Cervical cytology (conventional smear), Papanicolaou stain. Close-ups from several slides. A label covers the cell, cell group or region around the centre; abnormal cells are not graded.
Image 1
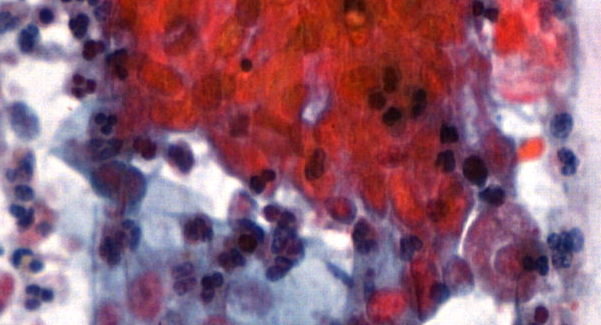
Classified as abnormal epithelial cells.
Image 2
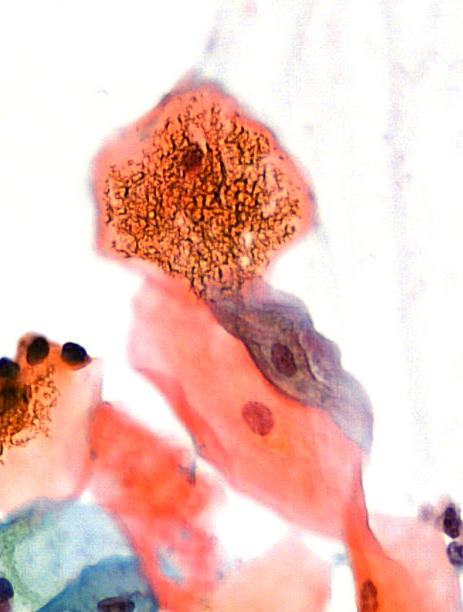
Classified as normal, NILM.
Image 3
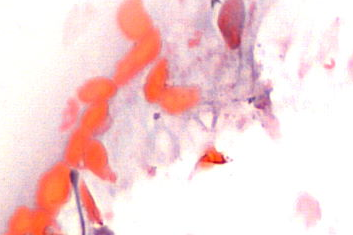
Seen here: not interpretable.
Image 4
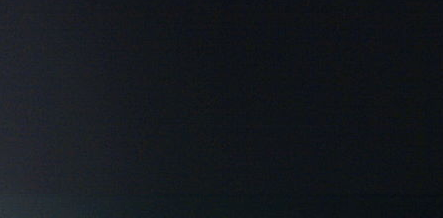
Read as not interpretable.
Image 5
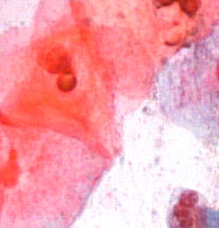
Interpretation: normal, NILM.
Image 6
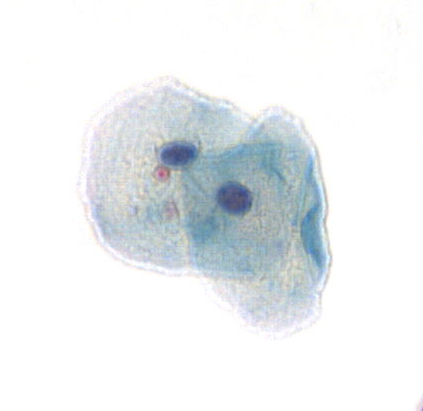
Seen here: normal, NILM.